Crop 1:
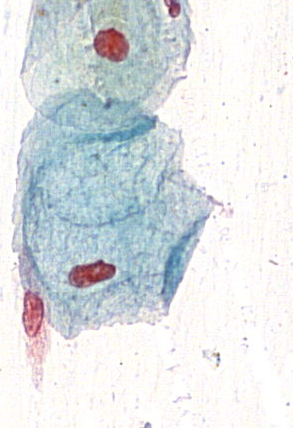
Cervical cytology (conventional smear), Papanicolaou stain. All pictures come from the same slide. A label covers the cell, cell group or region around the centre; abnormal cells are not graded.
Screening result: normal cells (NILM)
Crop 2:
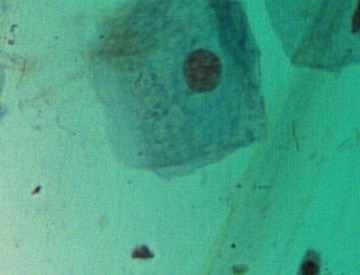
Screening result: normal cells (NILM)
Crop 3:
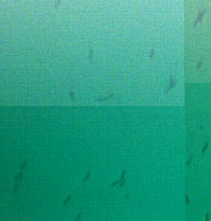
Screening result: unsuitable for assessment
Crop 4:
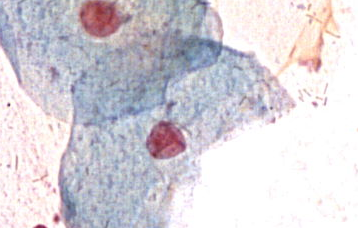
Screening result: normal cells (NILM)
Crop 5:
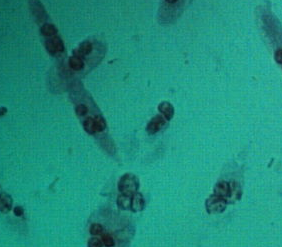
Screening result: normal cells (NILM)
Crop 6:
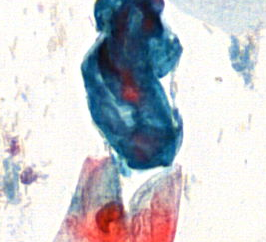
Screening result: normal cells (NILM)